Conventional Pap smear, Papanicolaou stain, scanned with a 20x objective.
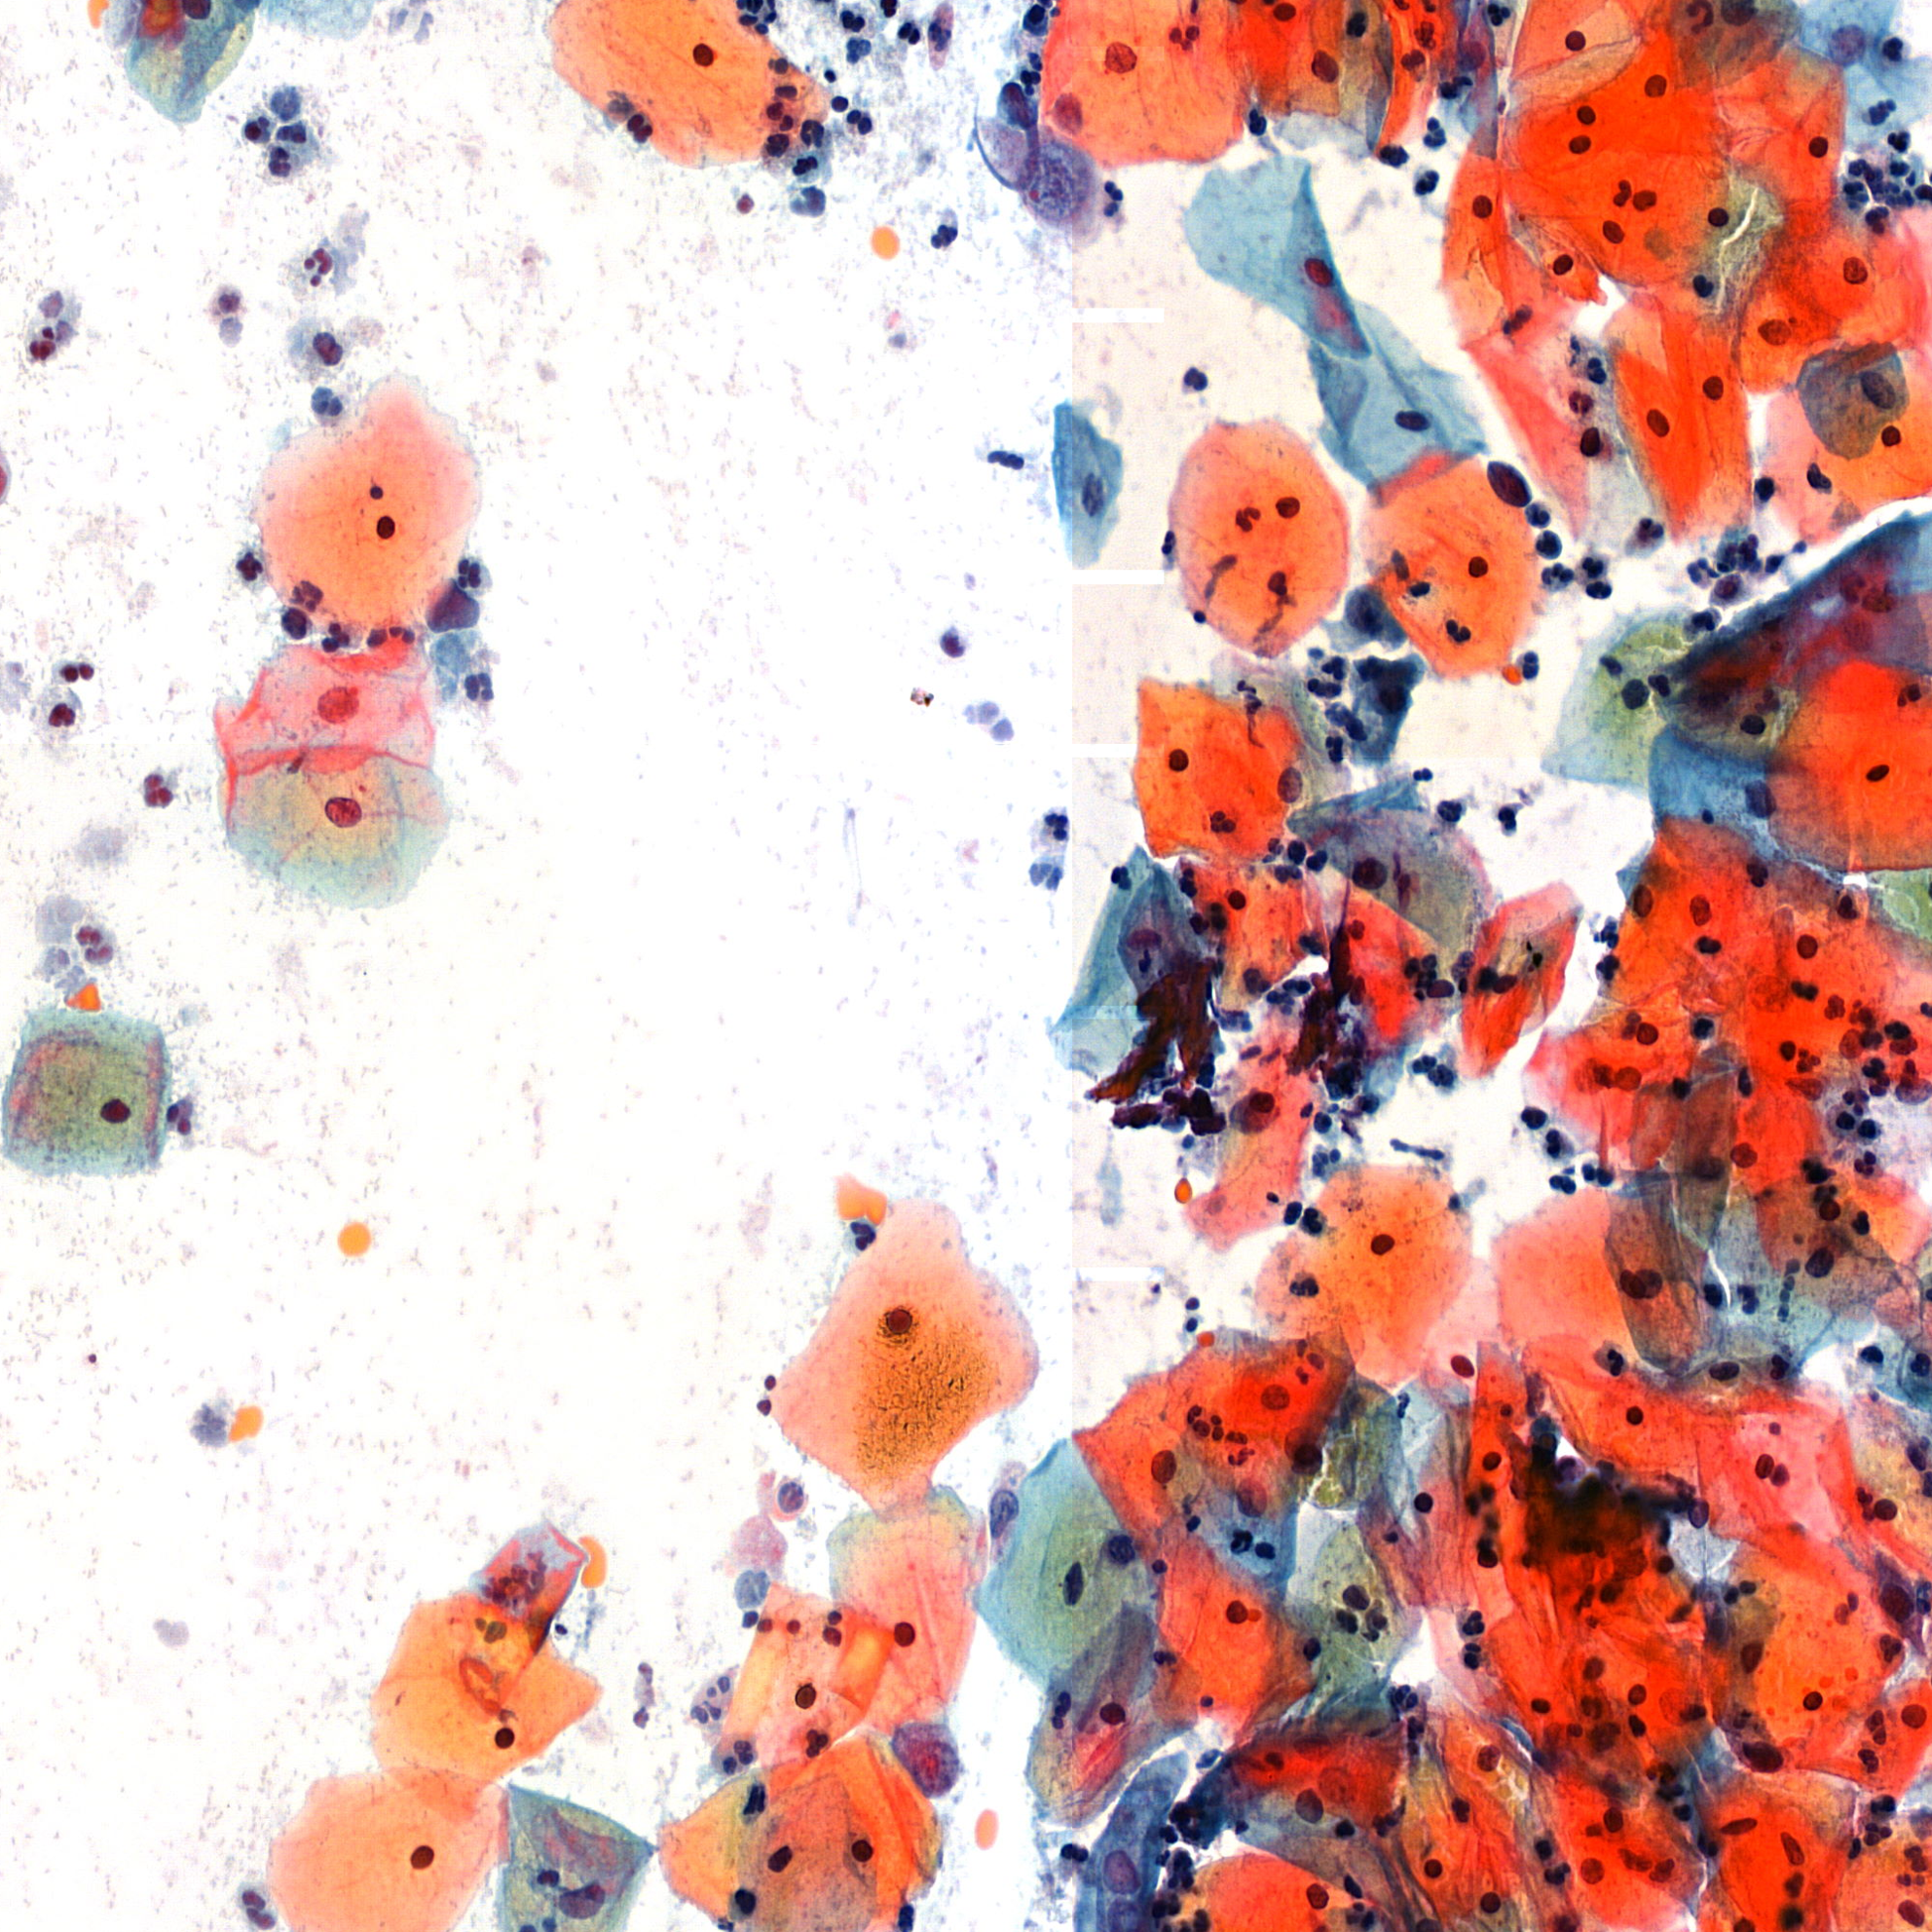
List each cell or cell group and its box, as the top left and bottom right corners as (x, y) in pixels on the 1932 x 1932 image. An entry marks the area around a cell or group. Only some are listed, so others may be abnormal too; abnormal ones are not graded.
Not interpretable at (25, 0), (347, 203)
Normal cells (NILM) at (141, 604), (531, 991)
Normal cells (NILM) at (1202, 689), (1589, 1052)
Normal cells (NILM) at (1239, 1543), (1459, 1767)
Normal cells (NILM) at (642, 1735), (961, 1932)